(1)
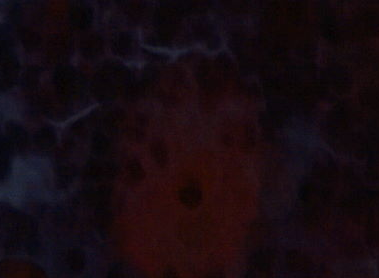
Papanicolaou-stained cervical smear.
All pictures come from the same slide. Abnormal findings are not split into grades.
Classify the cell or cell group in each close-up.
Read as not suitable for evaluation.
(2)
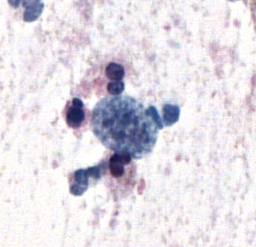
Read as not suitable for evaluation.
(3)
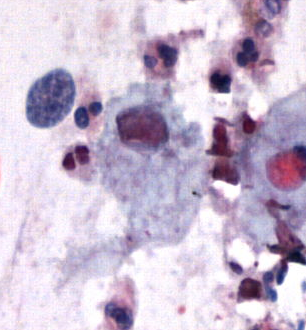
Interpretation: abnormal cells (epithelial cell abnormality).
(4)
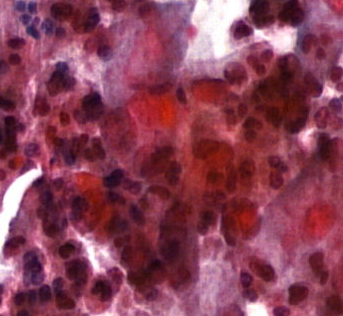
Not suitable for evaluation.
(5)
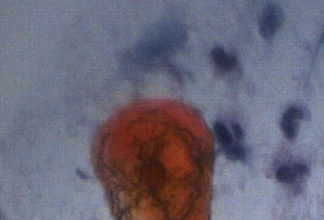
Not suitable for evaluation.